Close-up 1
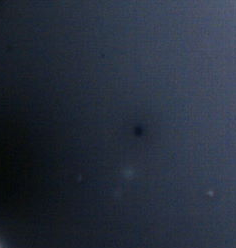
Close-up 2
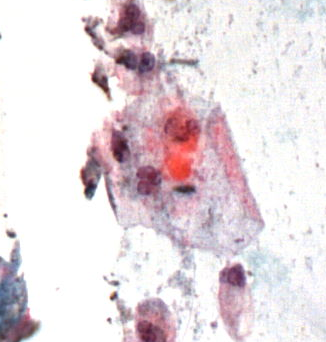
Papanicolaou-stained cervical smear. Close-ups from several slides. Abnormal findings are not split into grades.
{"close-up_1": "not interpretable", "close-up_2": "not interpretable"}